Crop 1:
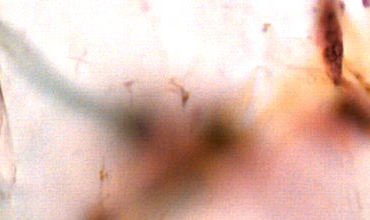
Papanicolaou-stained cervical smear.
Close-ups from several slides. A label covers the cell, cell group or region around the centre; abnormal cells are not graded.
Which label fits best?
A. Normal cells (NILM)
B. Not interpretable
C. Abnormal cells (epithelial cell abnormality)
B. Not interpretable
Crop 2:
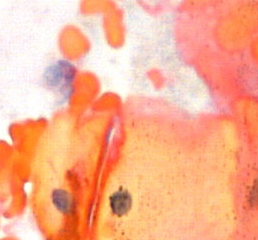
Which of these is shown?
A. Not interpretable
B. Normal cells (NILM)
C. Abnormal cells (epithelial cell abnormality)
B. Normal cells (NILM)